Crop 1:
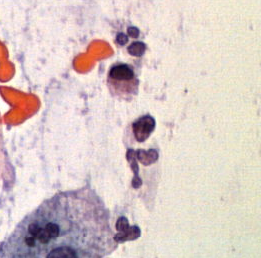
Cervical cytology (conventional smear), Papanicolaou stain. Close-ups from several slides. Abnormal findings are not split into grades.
Seen here: not interpretable.
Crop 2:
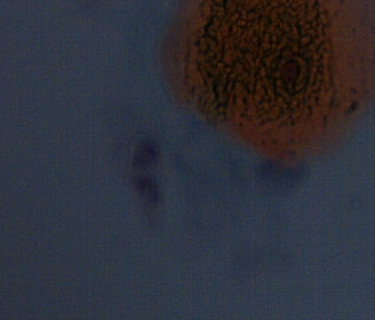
Classified as not interpretable.
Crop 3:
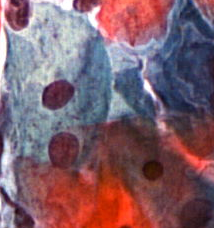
Normal, NILM.